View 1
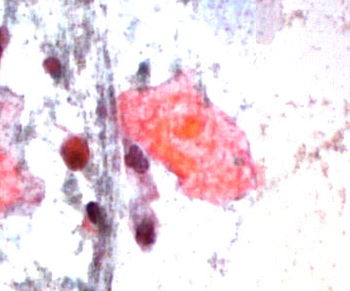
Conventional Pap smear, Papanicolaou stain, scanned with a 20x objective.
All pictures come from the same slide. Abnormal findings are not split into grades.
Not suitable for evaluation.
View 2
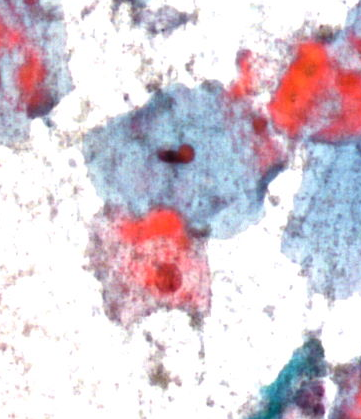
Interpretation: normal cells (NILM).
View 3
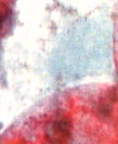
Read as not suitable for evaluation.